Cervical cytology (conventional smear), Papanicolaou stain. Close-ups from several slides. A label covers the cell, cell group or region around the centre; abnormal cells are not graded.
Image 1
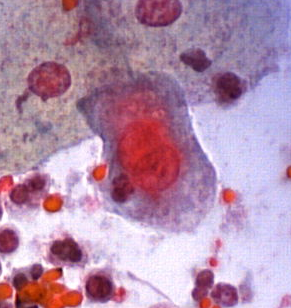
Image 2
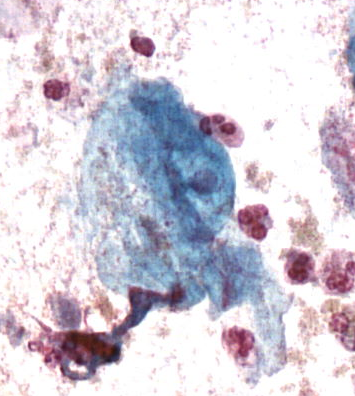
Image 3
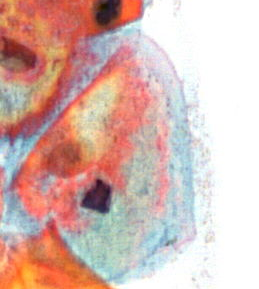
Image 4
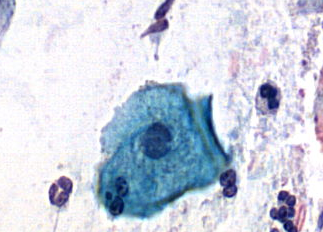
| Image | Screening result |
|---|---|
| 1 | epithelial cell abnormality |
| 2 | unsuitable for assessment |
| 3 | normal, NILM |
| 4 | normal, NILM |